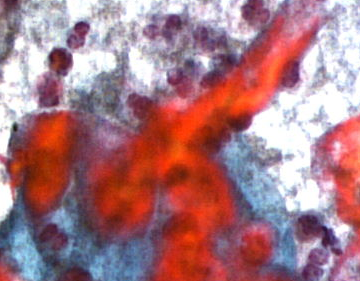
Digitized Pap smear, conventional preparation.
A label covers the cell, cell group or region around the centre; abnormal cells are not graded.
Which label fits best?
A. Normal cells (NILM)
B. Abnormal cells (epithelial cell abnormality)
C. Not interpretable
C. Not interpretable